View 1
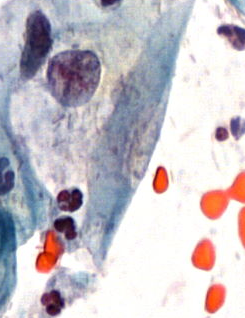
Papanicolaou-stained cervical smear.
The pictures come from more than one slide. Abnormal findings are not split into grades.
Abnormal epithelial cells.
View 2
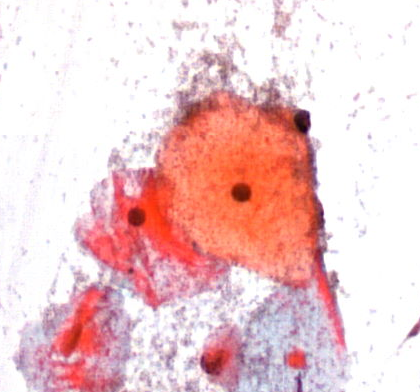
Interpretation: negative for intraepithelial lesion or malignancy (NILM).